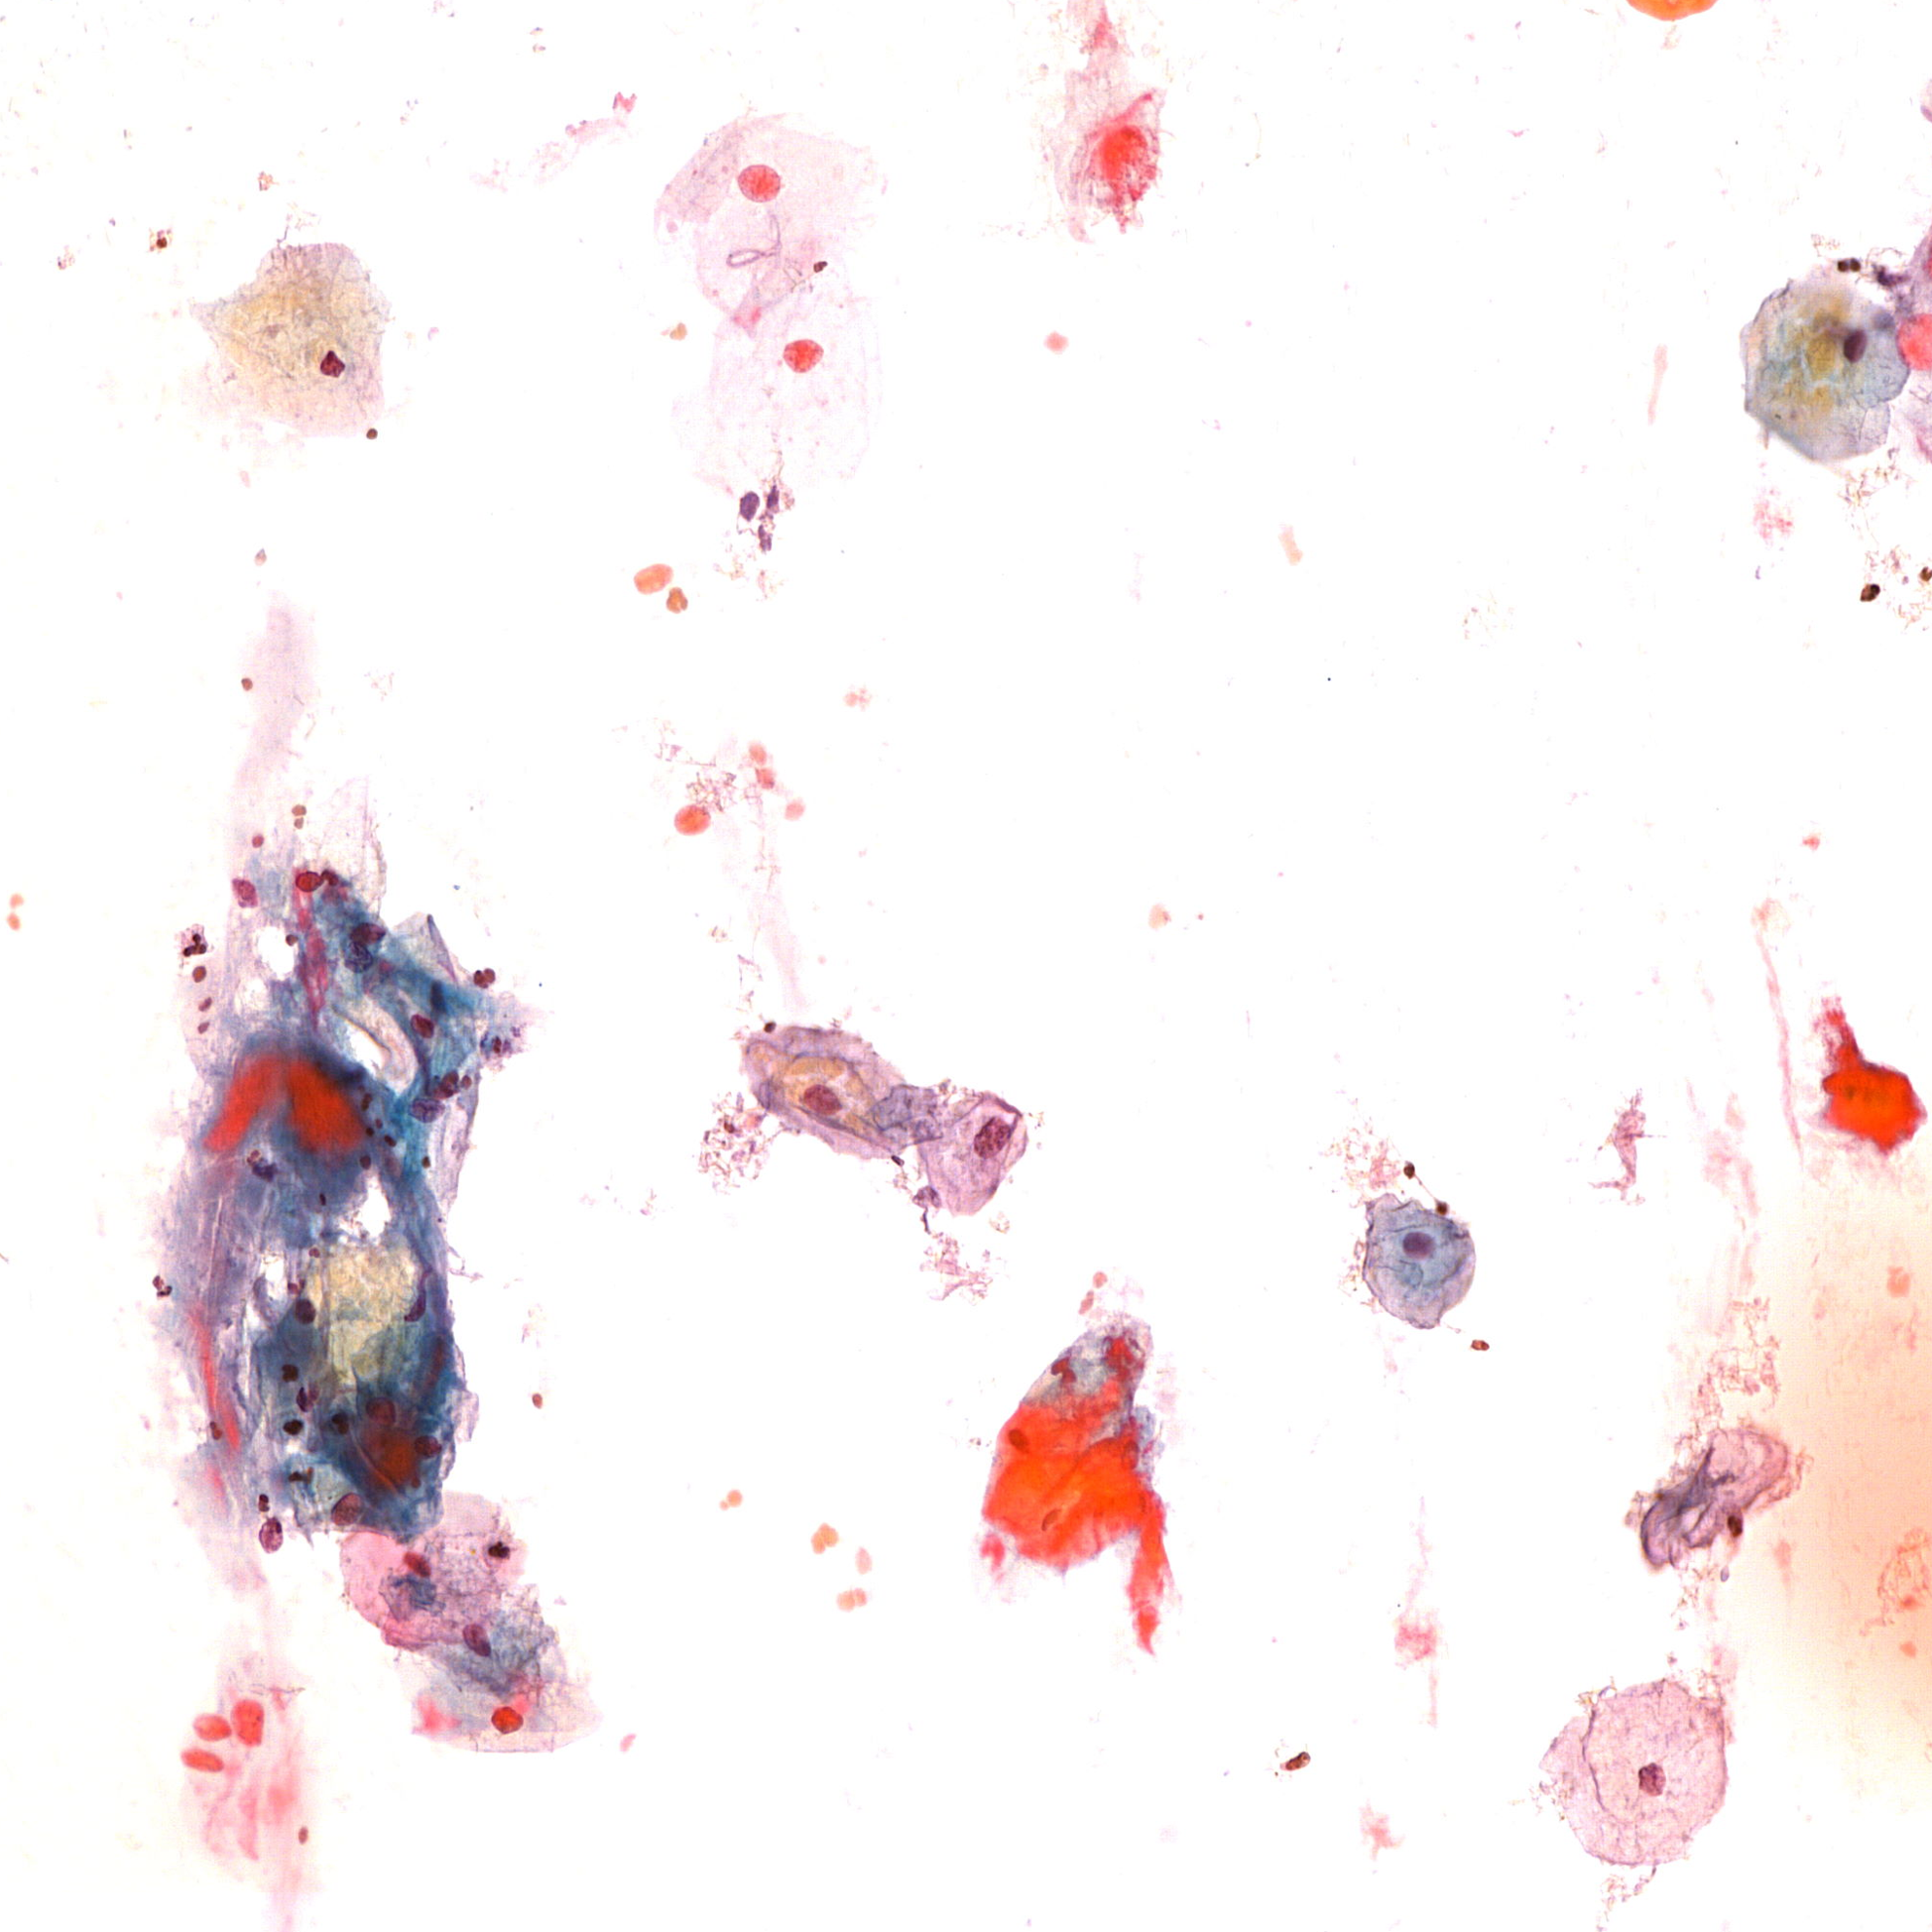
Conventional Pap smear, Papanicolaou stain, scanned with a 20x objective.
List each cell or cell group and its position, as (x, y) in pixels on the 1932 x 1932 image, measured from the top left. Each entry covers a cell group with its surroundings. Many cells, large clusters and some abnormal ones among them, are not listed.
Abnormal cells (epithelial cell abnormality): (880, 1118)
No epithelial abnormality (NILM): (1820, 368); (1417, 1263); (1650, 1766)